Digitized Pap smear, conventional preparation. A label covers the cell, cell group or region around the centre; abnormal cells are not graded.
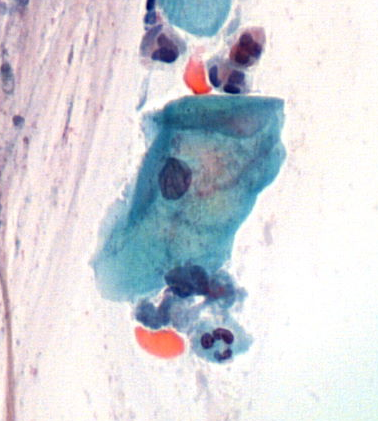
{"screening_result": "abnormal cells (epithelial cell abnormality)"}